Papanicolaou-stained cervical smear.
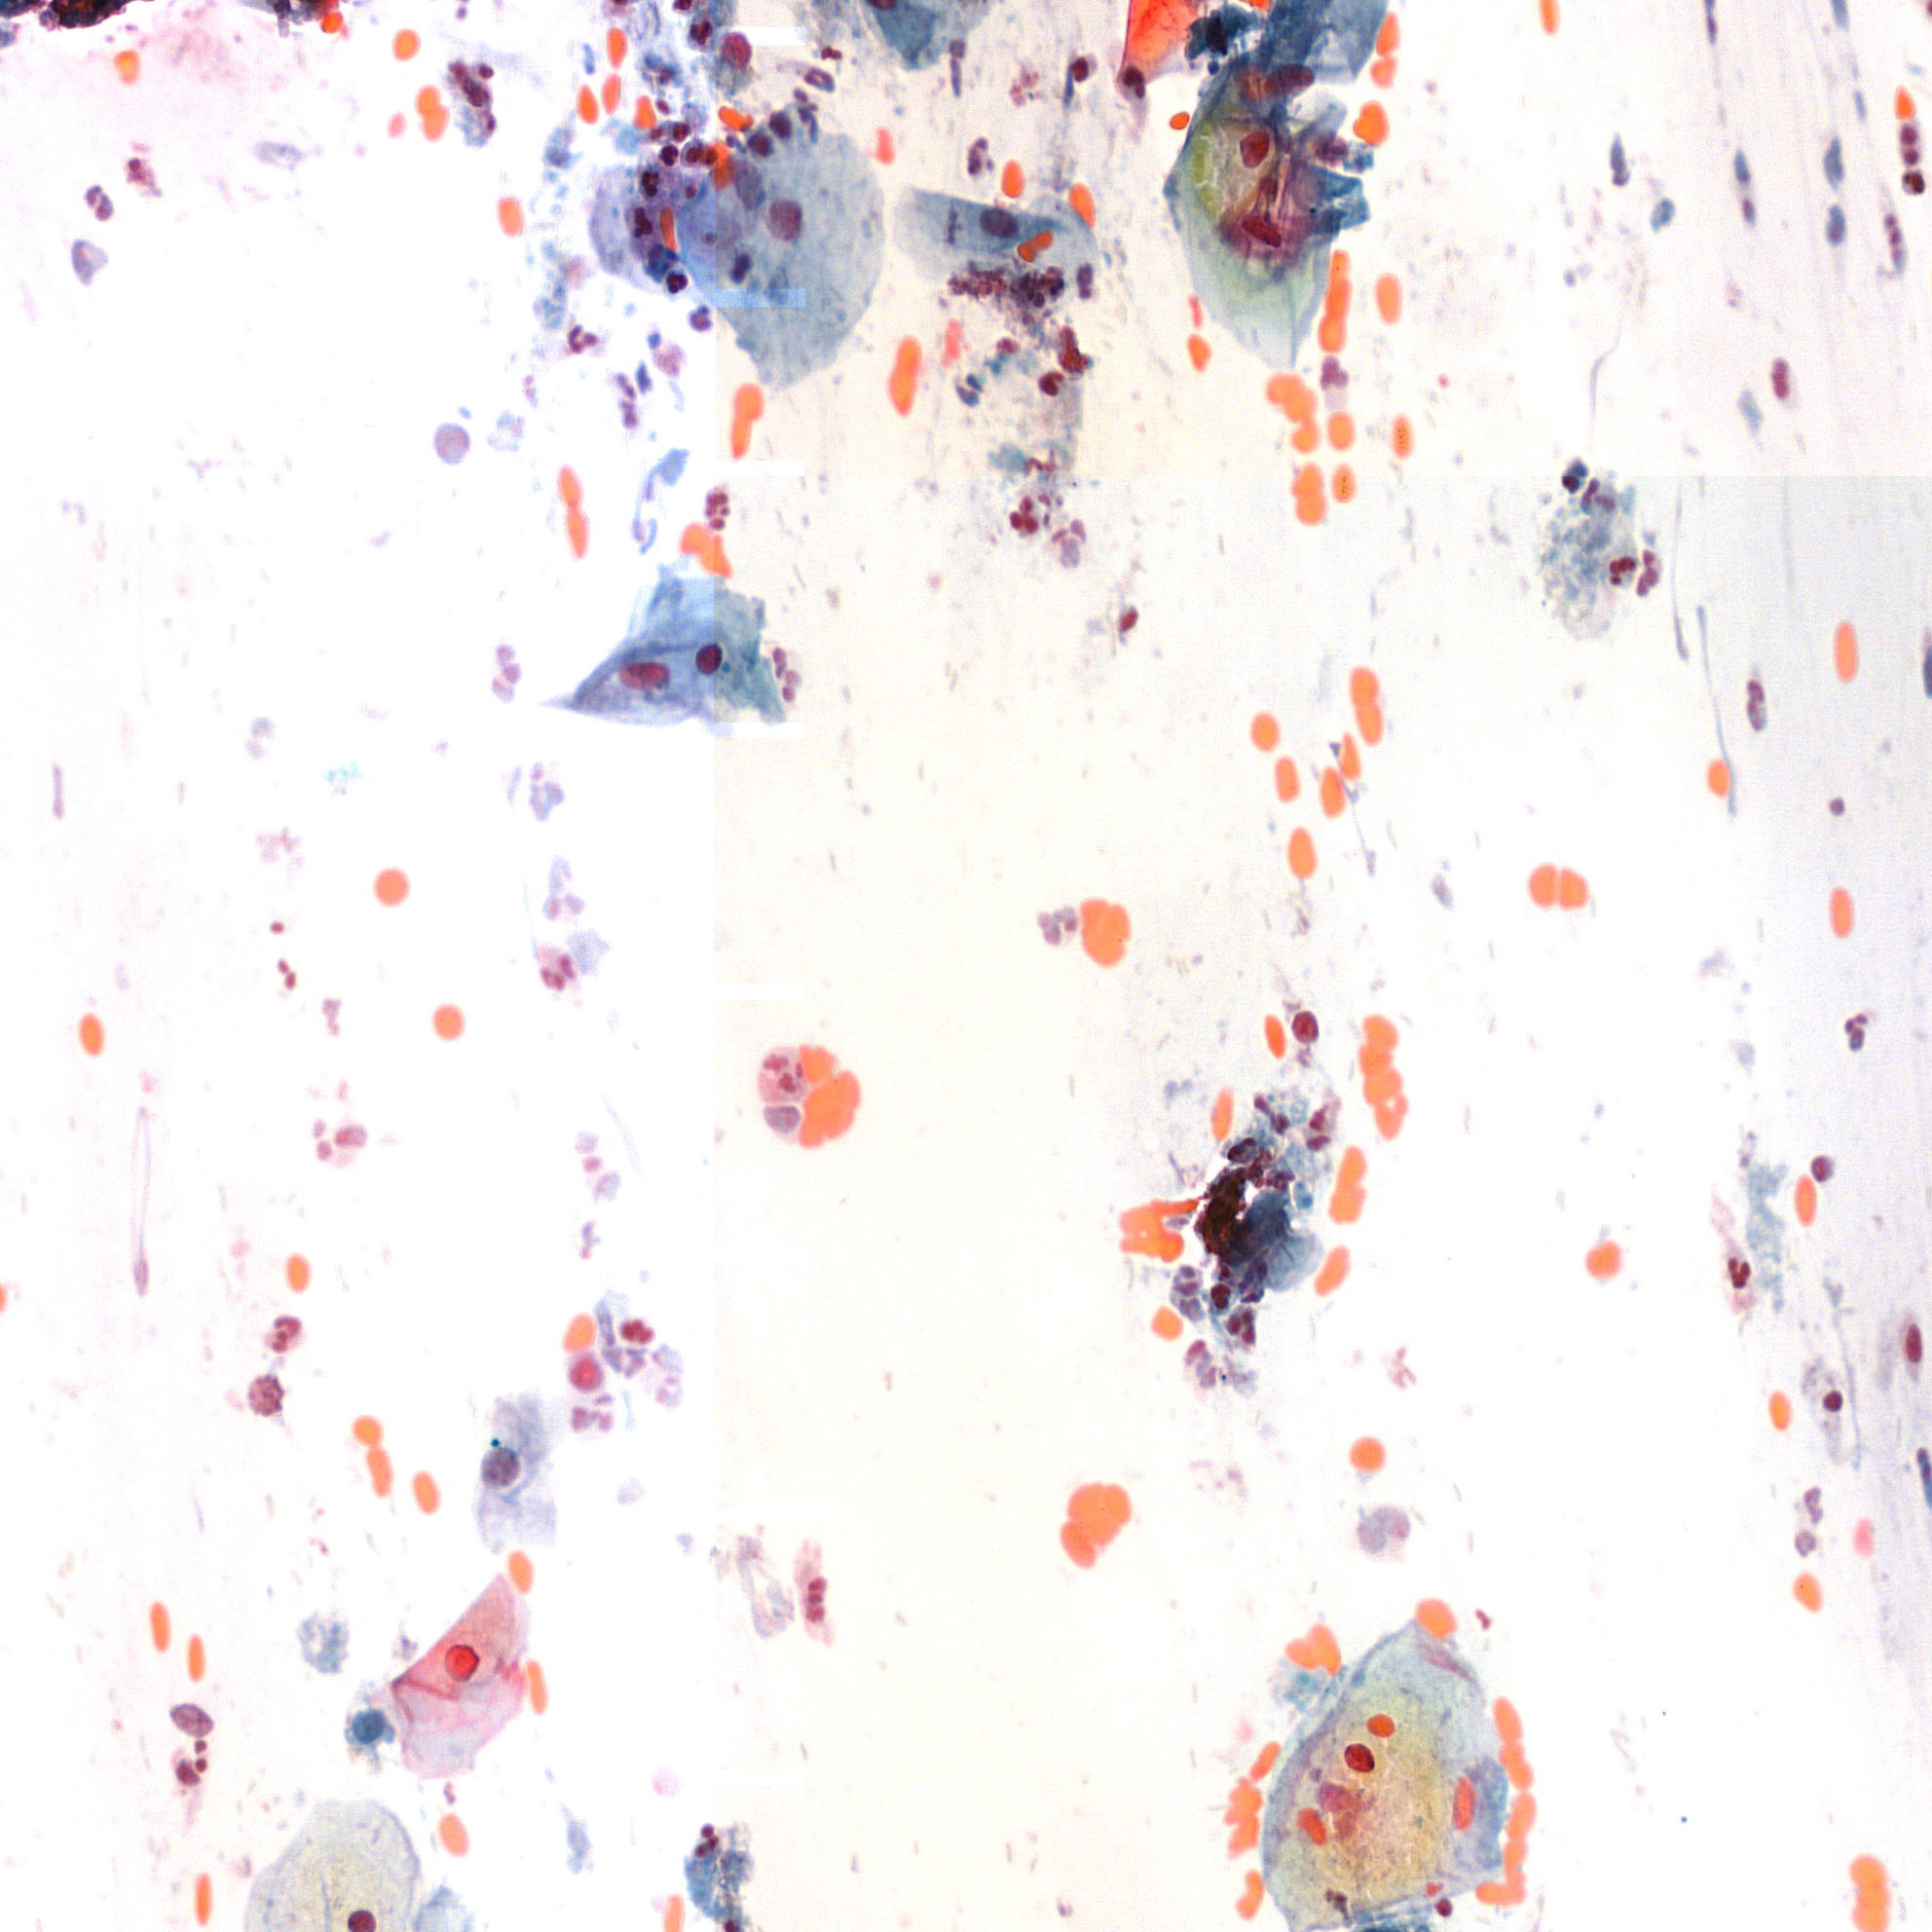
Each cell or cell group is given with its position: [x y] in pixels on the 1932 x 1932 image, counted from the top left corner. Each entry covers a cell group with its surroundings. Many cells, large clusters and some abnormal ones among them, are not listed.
1. Unsuitable for assessment: [926 23]
2. Negative for intraepithelial lesion or malignancy (NILM): [1275 213]
3. Negative for intraepithelial lesion or malignancy (NILM): [738 248]
4. Negative for intraepithelial lesion or malignancy (NILM): [1010 255]